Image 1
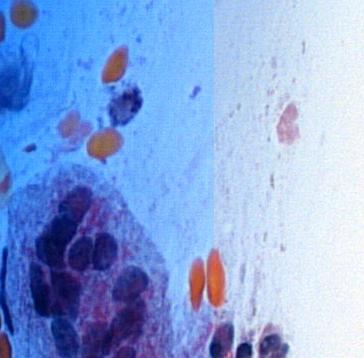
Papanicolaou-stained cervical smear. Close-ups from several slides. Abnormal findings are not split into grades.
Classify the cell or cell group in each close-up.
Classified as no epithelial abnormality (NILM).
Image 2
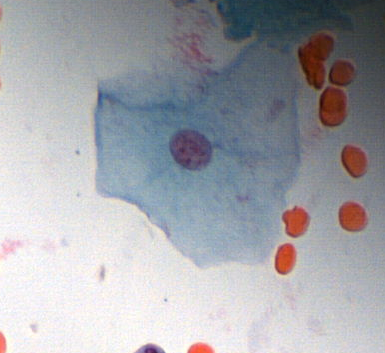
Interpretation: no epithelial abnormality (NILM).
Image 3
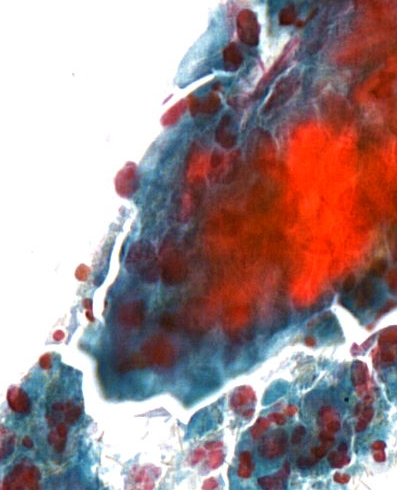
Interpretation: abnormal cells (epithelial cell abnormality).
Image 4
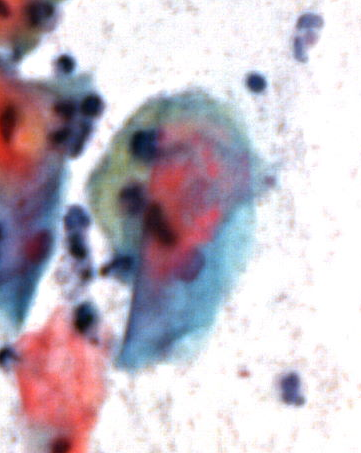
Classified as not suitable for evaluation.
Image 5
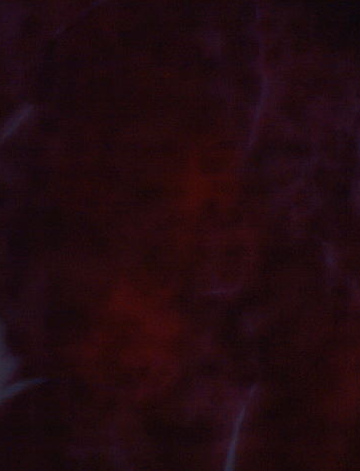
Not suitable for evaluation.